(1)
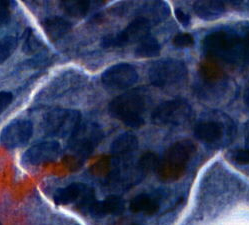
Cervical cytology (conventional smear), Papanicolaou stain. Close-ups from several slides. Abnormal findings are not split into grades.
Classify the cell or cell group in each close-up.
No epithelial abnormality (NILM).
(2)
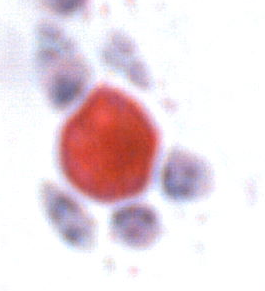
Seen here: abnormal epithelial cells.
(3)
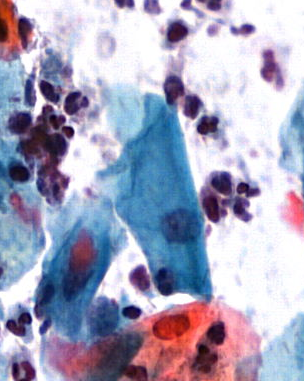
Read as no epithelial abnormality (NILM).
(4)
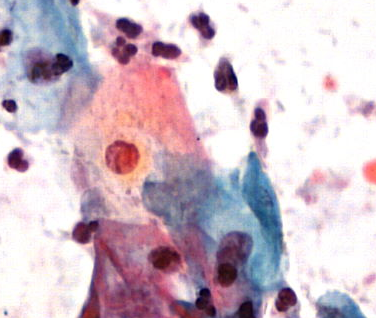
Seen here: no epithelial abnormality (NILM).
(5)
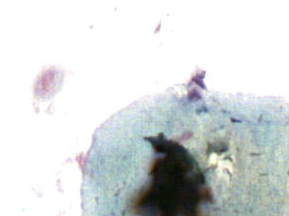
Interpretation: unsuitable for assessment.